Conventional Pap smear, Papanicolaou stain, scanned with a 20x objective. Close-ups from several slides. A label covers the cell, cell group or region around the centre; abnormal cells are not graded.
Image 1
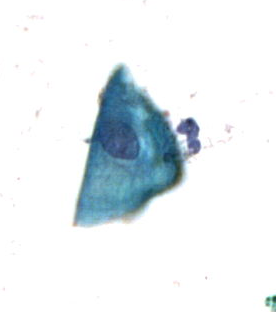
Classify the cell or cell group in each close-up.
Read as negative for intraepithelial lesion or malignancy (NILM).
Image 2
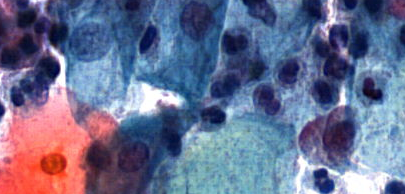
Read as negative for intraepithelial lesion or malignancy (NILM).
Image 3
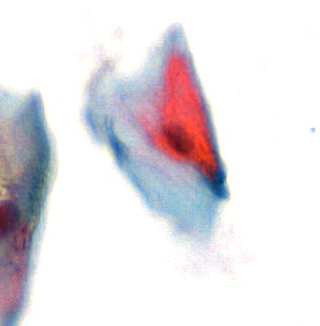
Interpretation: not suitable for evaluation.
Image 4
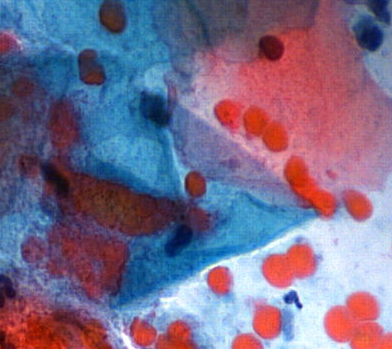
Negative for intraepithelial lesion or malignancy (NILM).
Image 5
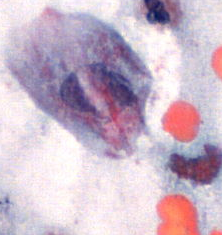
Classified as epithelial cell abnormality.